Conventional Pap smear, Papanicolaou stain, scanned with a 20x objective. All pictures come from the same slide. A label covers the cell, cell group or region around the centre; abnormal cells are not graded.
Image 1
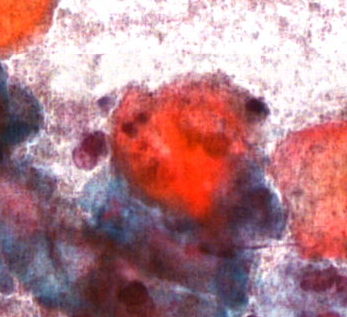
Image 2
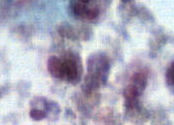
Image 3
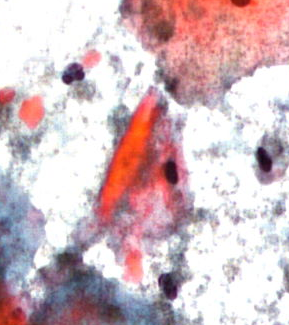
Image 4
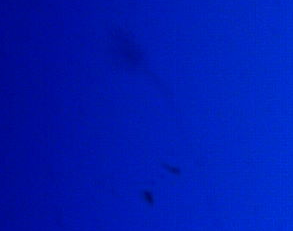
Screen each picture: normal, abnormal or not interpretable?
Image 1: unsuitable for assessment
Image 2: unsuitable for assessment
Image 3: unsuitable for assessment
Image 4: unsuitable for assessment